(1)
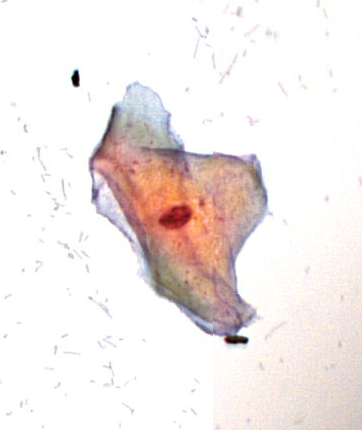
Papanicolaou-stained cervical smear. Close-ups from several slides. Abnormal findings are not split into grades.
Screening result: normal cells (NILM)
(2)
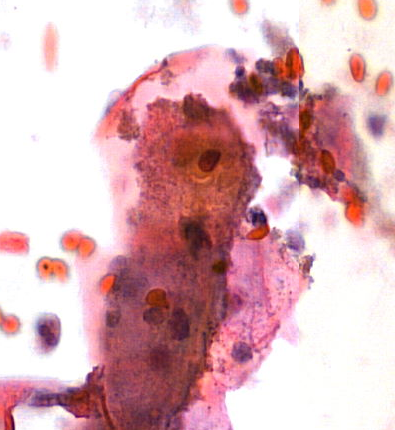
Screening result: not interpretable